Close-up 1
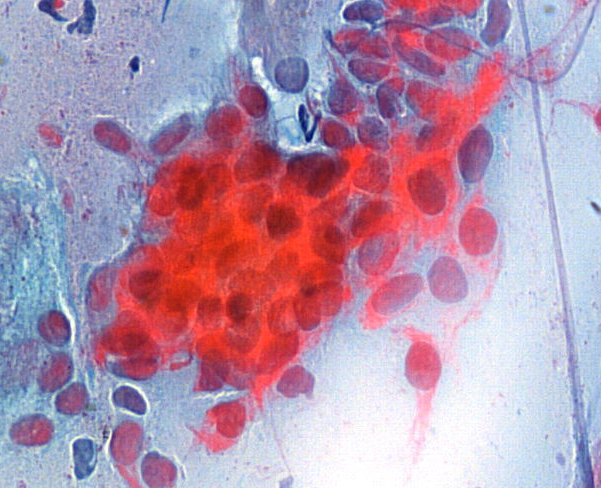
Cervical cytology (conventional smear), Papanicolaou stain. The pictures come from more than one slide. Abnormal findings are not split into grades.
Interpretation: abnormal epithelial cells.
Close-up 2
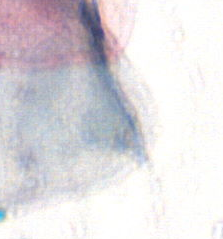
Not suitable for evaluation.
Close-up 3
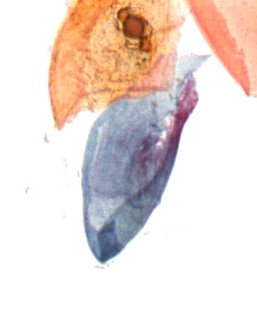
Interpretation: normal cells (NILM).
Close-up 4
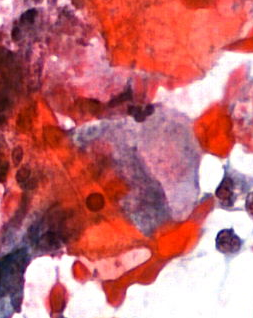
Classified as normal cells (NILM).
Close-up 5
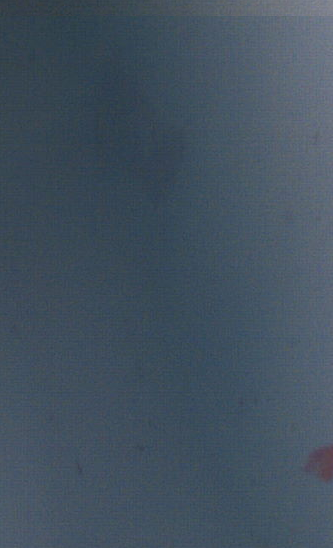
Interpretation: not suitable for evaluation.
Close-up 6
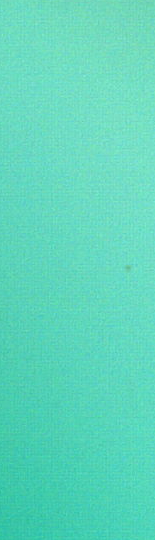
Read as not suitable for evaluation.